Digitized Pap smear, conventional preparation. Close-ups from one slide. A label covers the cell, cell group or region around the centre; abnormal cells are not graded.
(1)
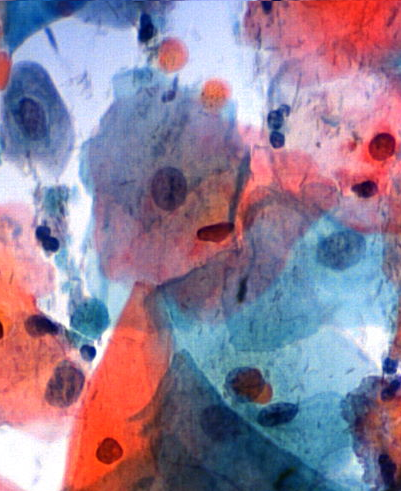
Screening result: negative for intraepithelial lesion or malignancy (NILM)
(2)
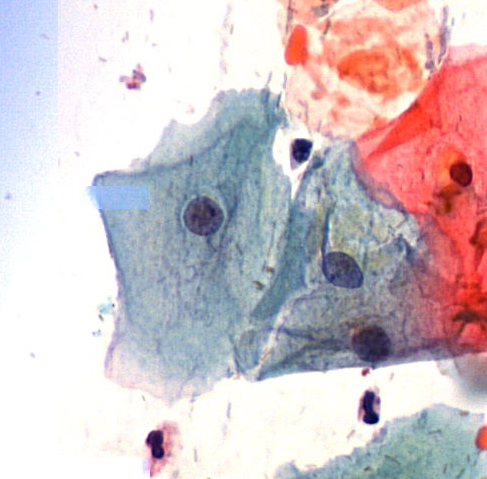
Screening result: negative for intraepithelial lesion or malignancy (NILM)
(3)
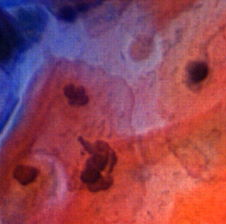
Screening result: negative for intraepithelial lesion or malignancy (NILM)